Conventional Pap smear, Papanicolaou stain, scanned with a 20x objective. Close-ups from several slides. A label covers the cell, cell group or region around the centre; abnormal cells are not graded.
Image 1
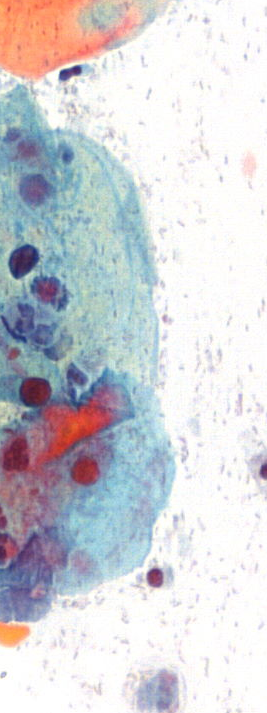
Seen here: normal cells (NILM).
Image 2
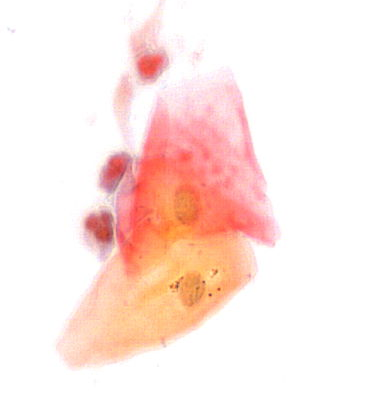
Read as normal cells (NILM).
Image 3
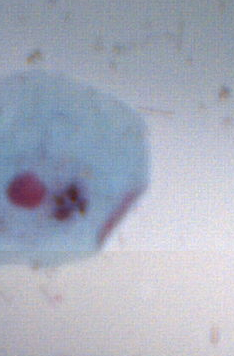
Read as not suitable for evaluation.
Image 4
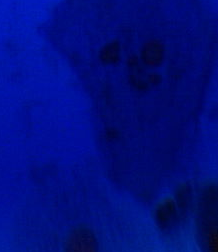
Seen here: not suitable for evaluation.